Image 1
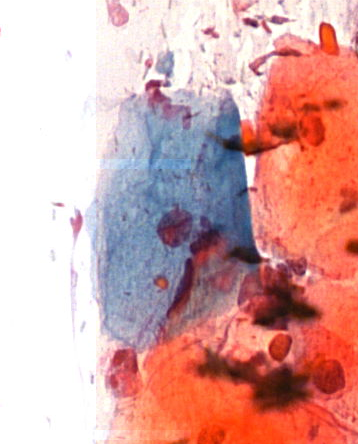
Conventional Pap smear, Papanicolaou stain, scanned with a 20x objective.
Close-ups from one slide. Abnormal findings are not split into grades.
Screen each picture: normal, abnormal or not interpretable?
Seen here: negative for intraepithelial lesion or malignancy (NILM).
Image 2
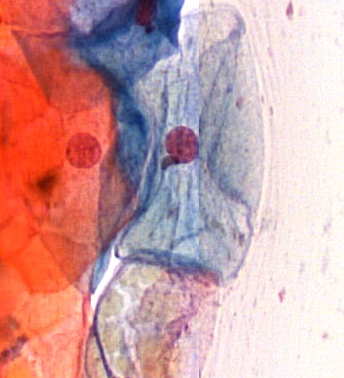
Classified as negative for intraepithelial lesion or malignancy (NILM).
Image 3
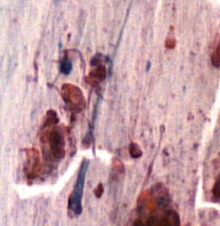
Seen here: unsuitable for assessment.
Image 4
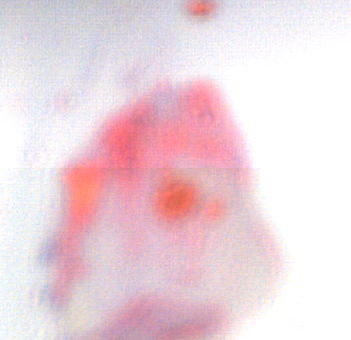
Read as unsuitable for assessment.
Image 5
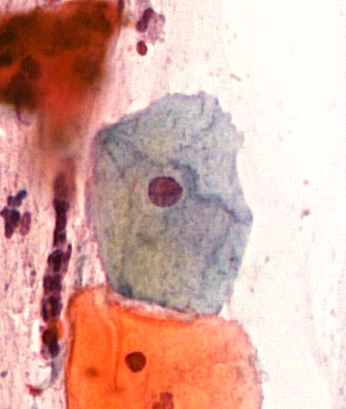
Seen here: negative for intraepithelial lesion or malignancy (NILM).